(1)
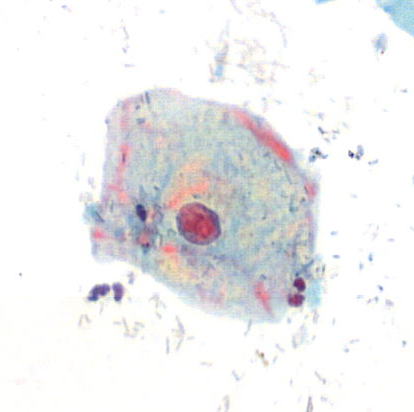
Digitized Pap smear, conventional preparation.
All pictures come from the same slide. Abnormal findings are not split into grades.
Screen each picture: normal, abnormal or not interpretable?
Read as no epithelial abnormality (NILM).
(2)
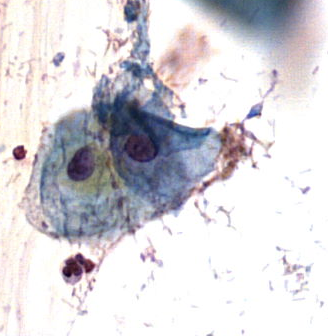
No epithelial abnormality (NILM).